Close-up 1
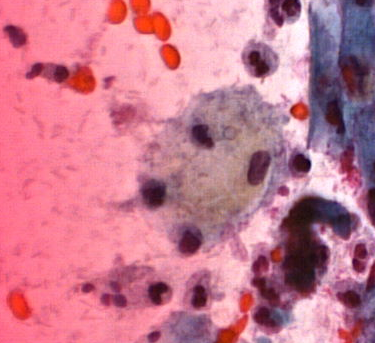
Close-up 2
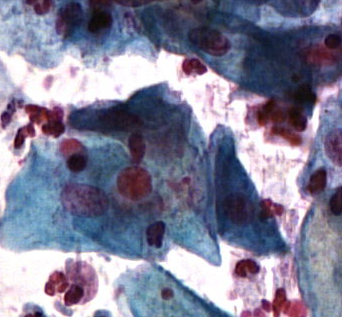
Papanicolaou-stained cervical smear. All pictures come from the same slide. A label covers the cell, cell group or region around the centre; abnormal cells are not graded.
Close-up 1: no epithelial abnormality (NILM)
Close-up 2: abnormal epithelial cells